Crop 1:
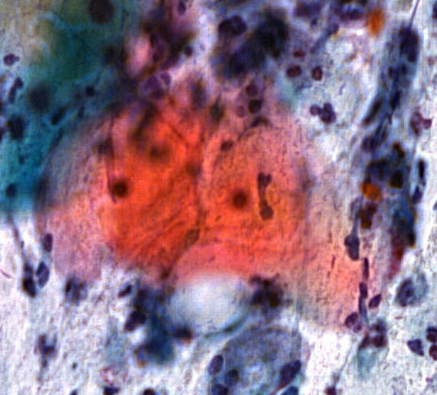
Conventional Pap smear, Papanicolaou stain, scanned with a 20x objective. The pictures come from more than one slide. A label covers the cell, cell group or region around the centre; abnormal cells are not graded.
Screening result: unsuitable for assessment
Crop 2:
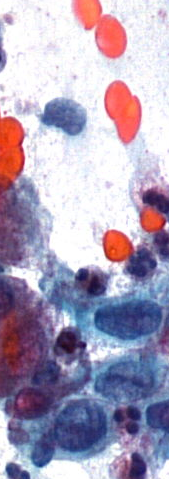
Screening result: epithelial cell abnormality
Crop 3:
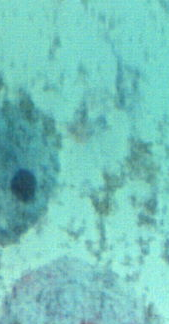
Screening result: unsuitable for assessment
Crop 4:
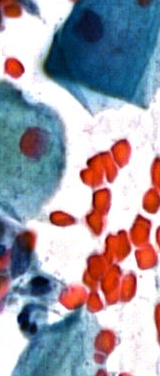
Screening result: normal, NILM
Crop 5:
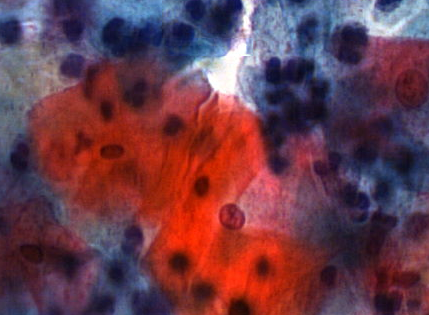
Screening result: normal, NILM